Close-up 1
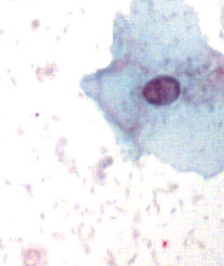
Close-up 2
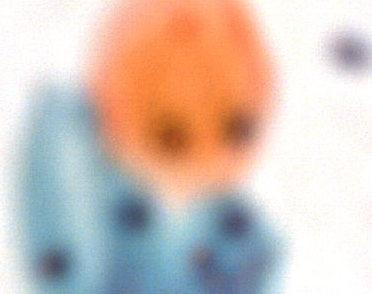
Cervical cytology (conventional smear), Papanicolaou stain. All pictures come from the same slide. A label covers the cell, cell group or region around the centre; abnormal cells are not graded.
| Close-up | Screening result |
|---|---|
| 1 | normal cells (NILM) |
| 2 | not suitable for evaluation |